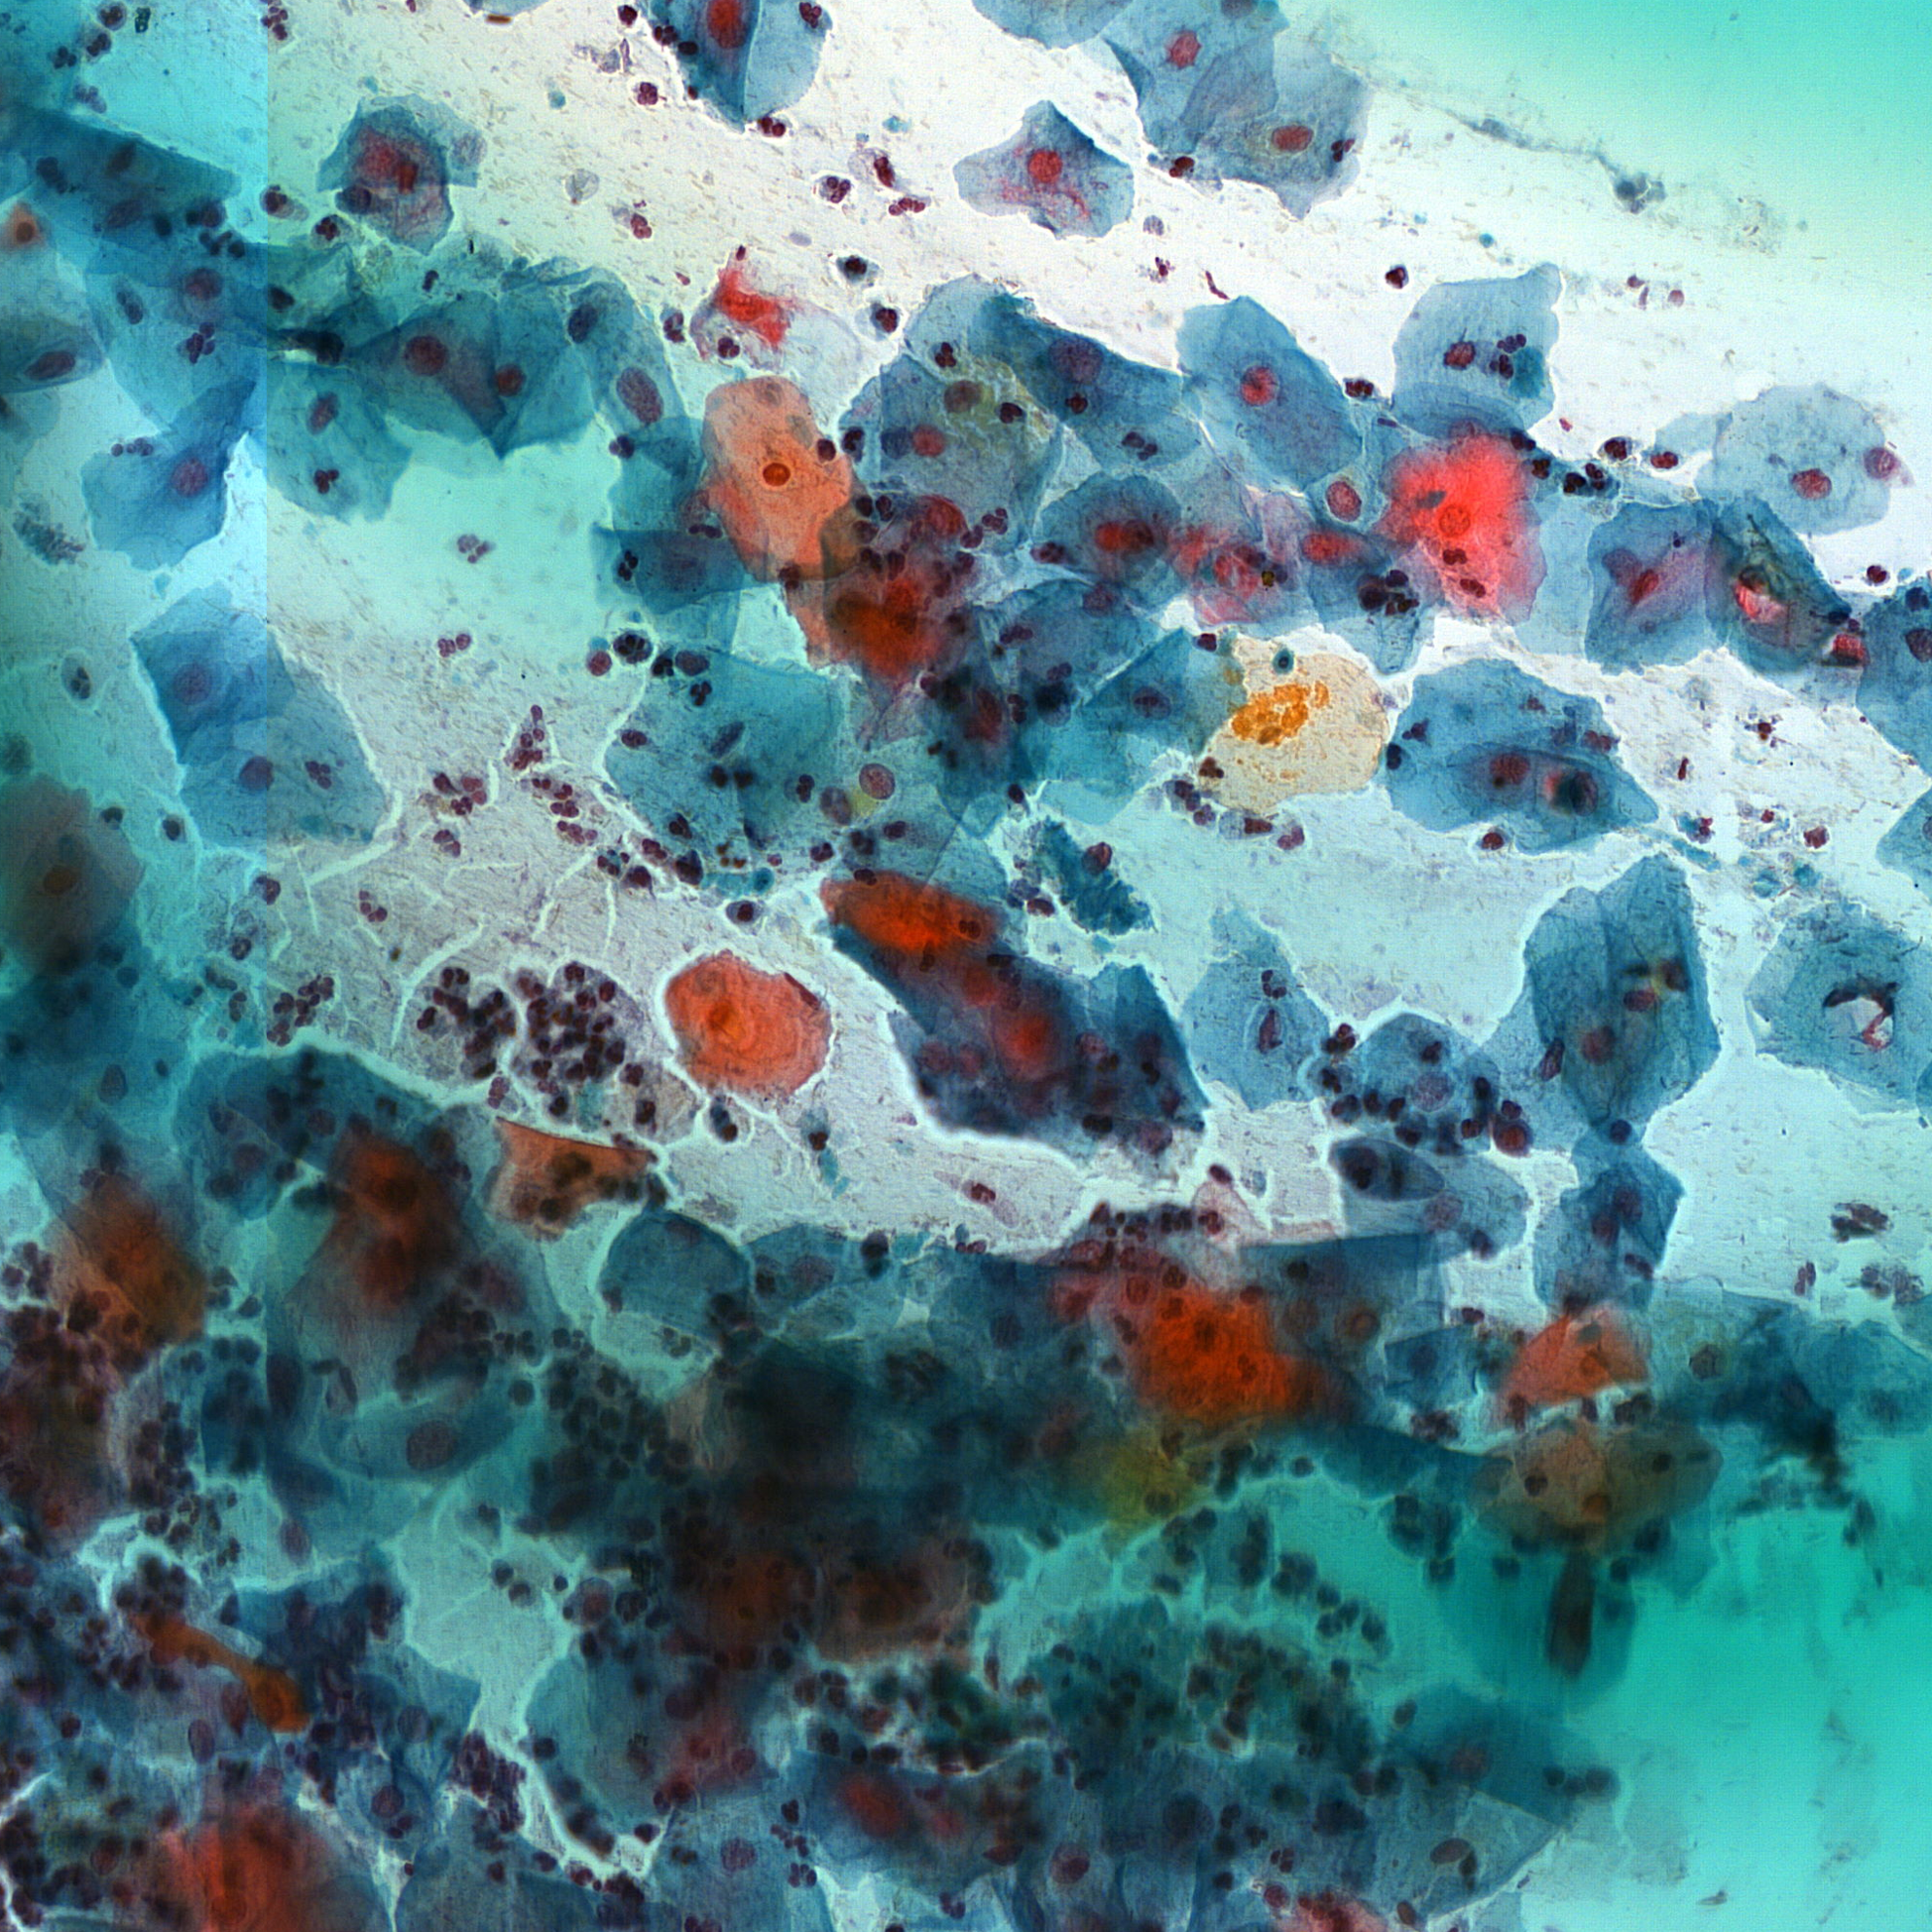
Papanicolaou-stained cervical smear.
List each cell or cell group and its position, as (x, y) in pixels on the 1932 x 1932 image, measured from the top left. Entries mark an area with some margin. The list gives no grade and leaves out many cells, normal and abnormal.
Normal cells (NILM): (1896, 668); (938, 785); (1613, 1360); (1753, 1364)